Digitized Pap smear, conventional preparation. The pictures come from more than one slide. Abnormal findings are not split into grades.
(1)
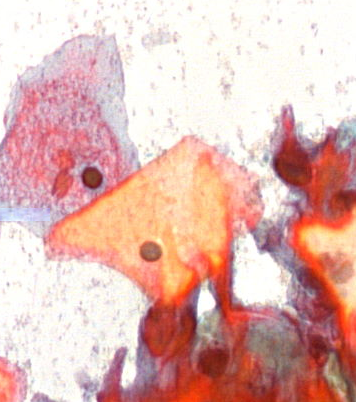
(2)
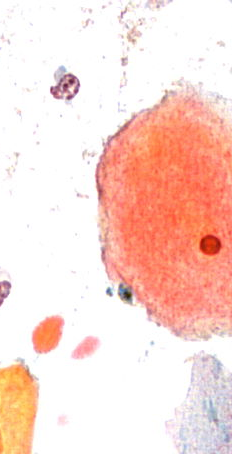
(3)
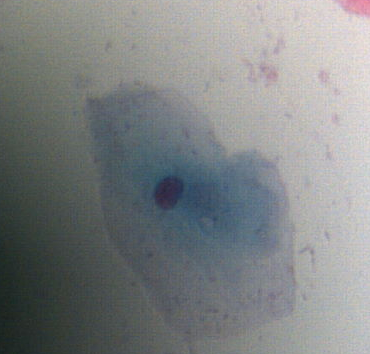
Image 1: negative for intraepithelial lesion or malignancy (NILM)
Image 2: negative for intraepithelial lesion or malignancy (NILM)
Image 3: negative for intraepithelial lesion or malignancy (NILM)